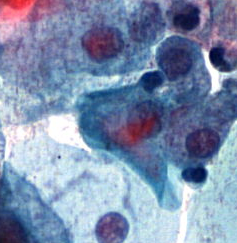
Digitized Pap smear, conventional preparation.
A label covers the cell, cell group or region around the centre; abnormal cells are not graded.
Interpretation: abnormal epithelial cells.